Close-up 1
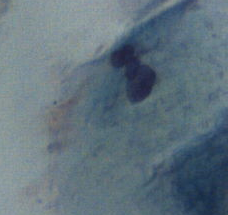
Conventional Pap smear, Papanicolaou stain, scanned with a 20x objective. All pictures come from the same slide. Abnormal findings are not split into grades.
Screening result: normal cells (NILM)
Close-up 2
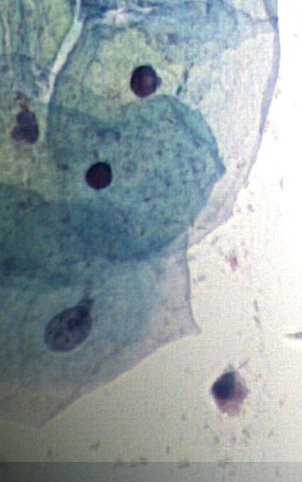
Screening result: normal cells (NILM)
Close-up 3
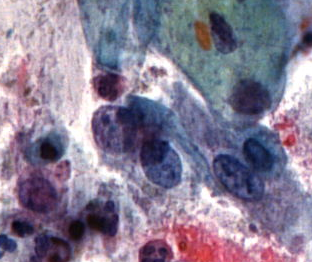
Screening result: epithelial cell abnormality
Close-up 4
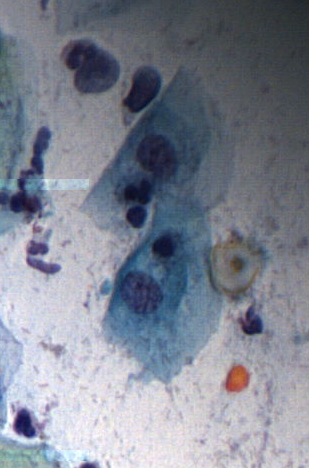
Screening result: epithelial cell abnormality